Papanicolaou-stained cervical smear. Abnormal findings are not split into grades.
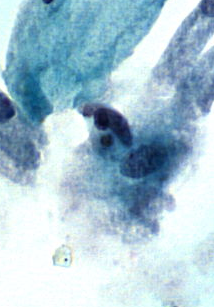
Interpretation: no epithelial abnormality (NILM).